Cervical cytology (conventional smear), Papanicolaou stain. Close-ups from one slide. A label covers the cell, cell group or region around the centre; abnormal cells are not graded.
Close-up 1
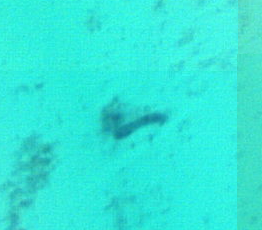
Interpretation: unsuitable for assessment.
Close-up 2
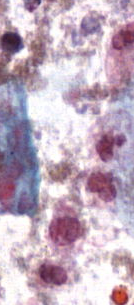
Interpretation: unsuitable for assessment.
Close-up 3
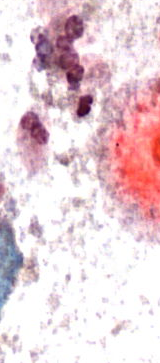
Interpretation: unsuitable for assessment.
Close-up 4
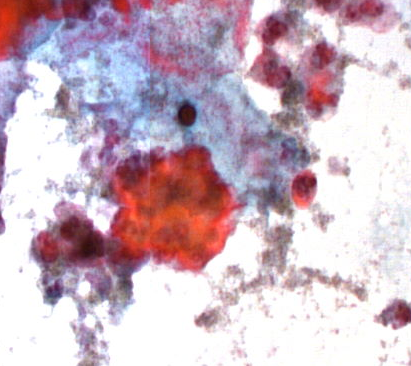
Classified as unsuitable for assessment.
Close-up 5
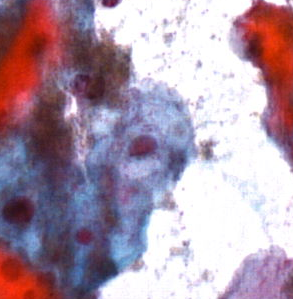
Normal, NILM.